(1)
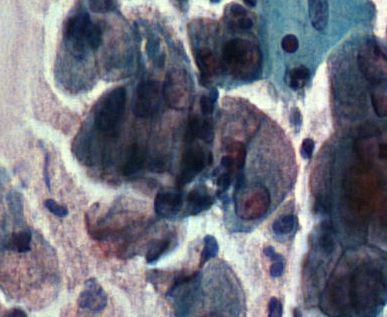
Papanicolaou-stained cervical smear.
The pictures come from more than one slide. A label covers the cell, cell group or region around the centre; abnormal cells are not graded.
Classified as abnormal cells (epithelial cell abnormality).
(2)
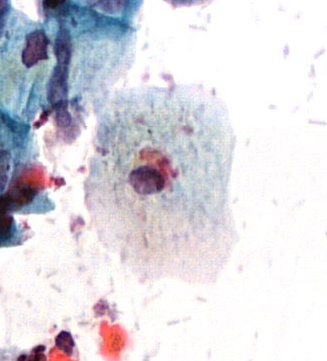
Seen here: negative for intraepithelial lesion or malignancy (NILM).
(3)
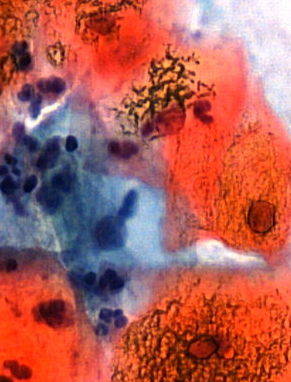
Classified as not interpretable.
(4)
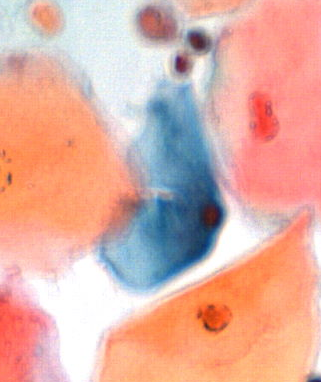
Not interpretable.
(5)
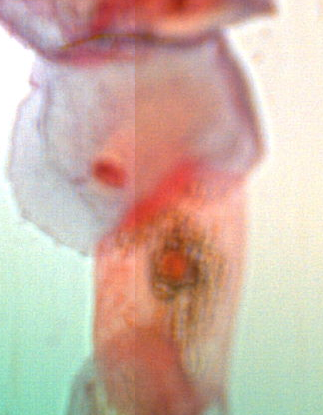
Interpretation: not interpretable.
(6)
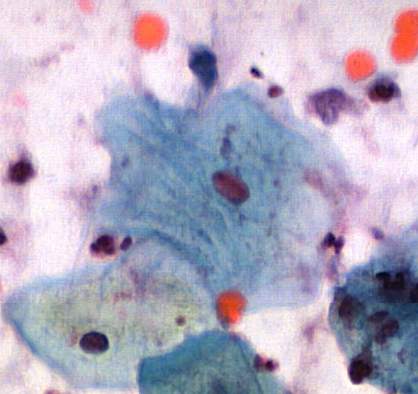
Interpretation: negative for intraepithelial lesion or malignancy (NILM).